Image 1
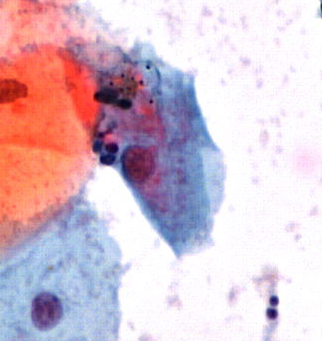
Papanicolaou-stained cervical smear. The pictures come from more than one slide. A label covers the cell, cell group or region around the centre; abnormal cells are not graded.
Interpretation: negative for intraepithelial lesion or malignancy (NILM).
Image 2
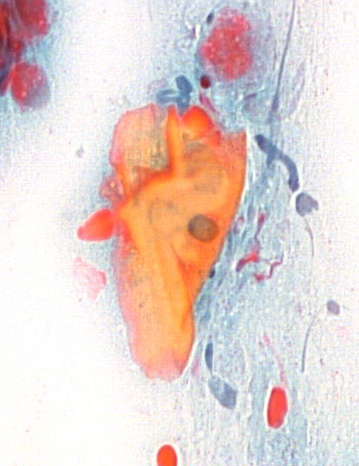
Seen here: negative for intraepithelial lesion or malignancy (NILM).
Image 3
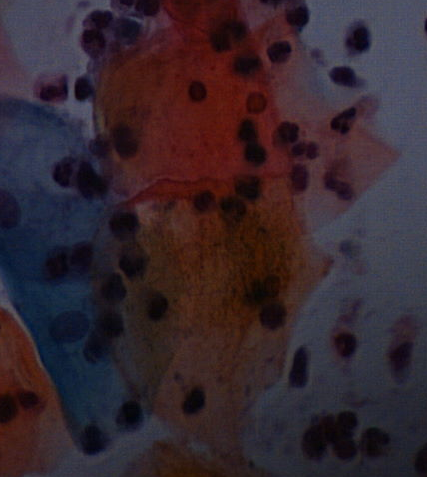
Interpretation: negative for intraepithelial lesion or malignancy (NILM).
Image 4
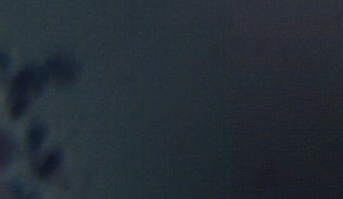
Classified as unsuitable for assessment.
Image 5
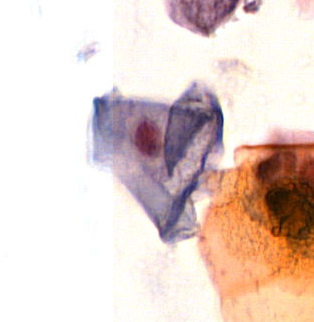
Negative for intraepithelial lesion or malignancy (NILM).
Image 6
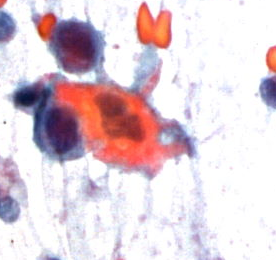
Classified as abnormal cells (epithelial cell abnormality).
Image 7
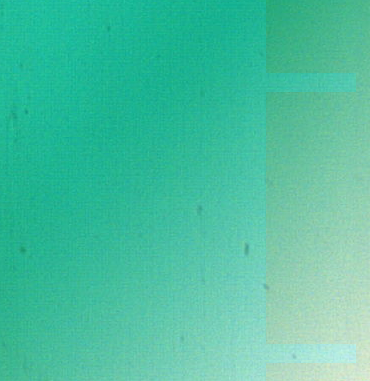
Unsuitable for assessment.
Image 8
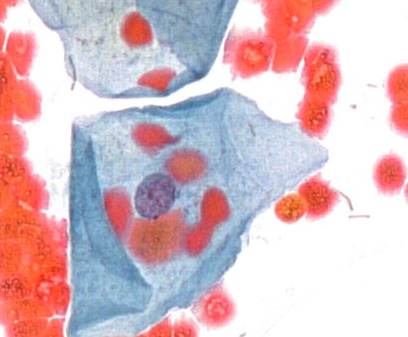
Read as negative for intraepithelial lesion or malignancy (NILM).